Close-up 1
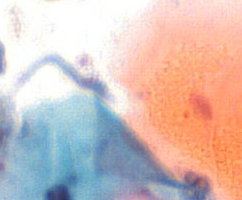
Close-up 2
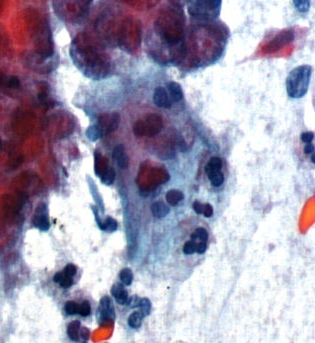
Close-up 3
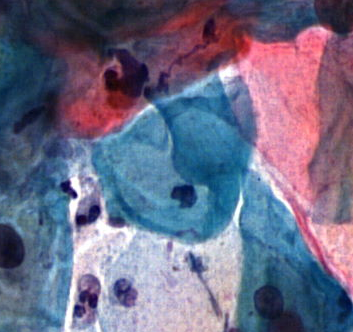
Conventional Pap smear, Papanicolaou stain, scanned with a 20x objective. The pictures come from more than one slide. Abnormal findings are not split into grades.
Close-up 1: not interpretable
Close-up 2: epithelial cell abnormality
Close-up 3: normal, NILM